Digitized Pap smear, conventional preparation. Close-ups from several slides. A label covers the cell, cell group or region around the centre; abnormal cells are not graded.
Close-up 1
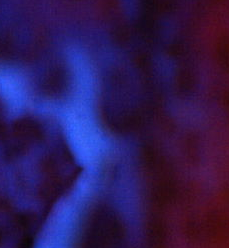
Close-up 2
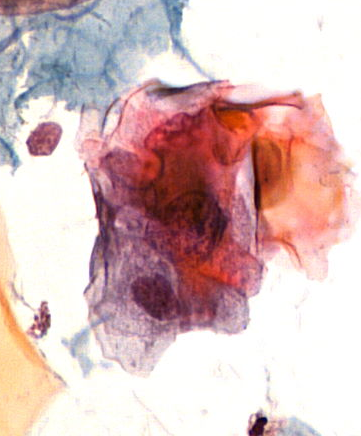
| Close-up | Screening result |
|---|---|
| 1 | not interpretable |
| 2 | epithelial cell abnormality |